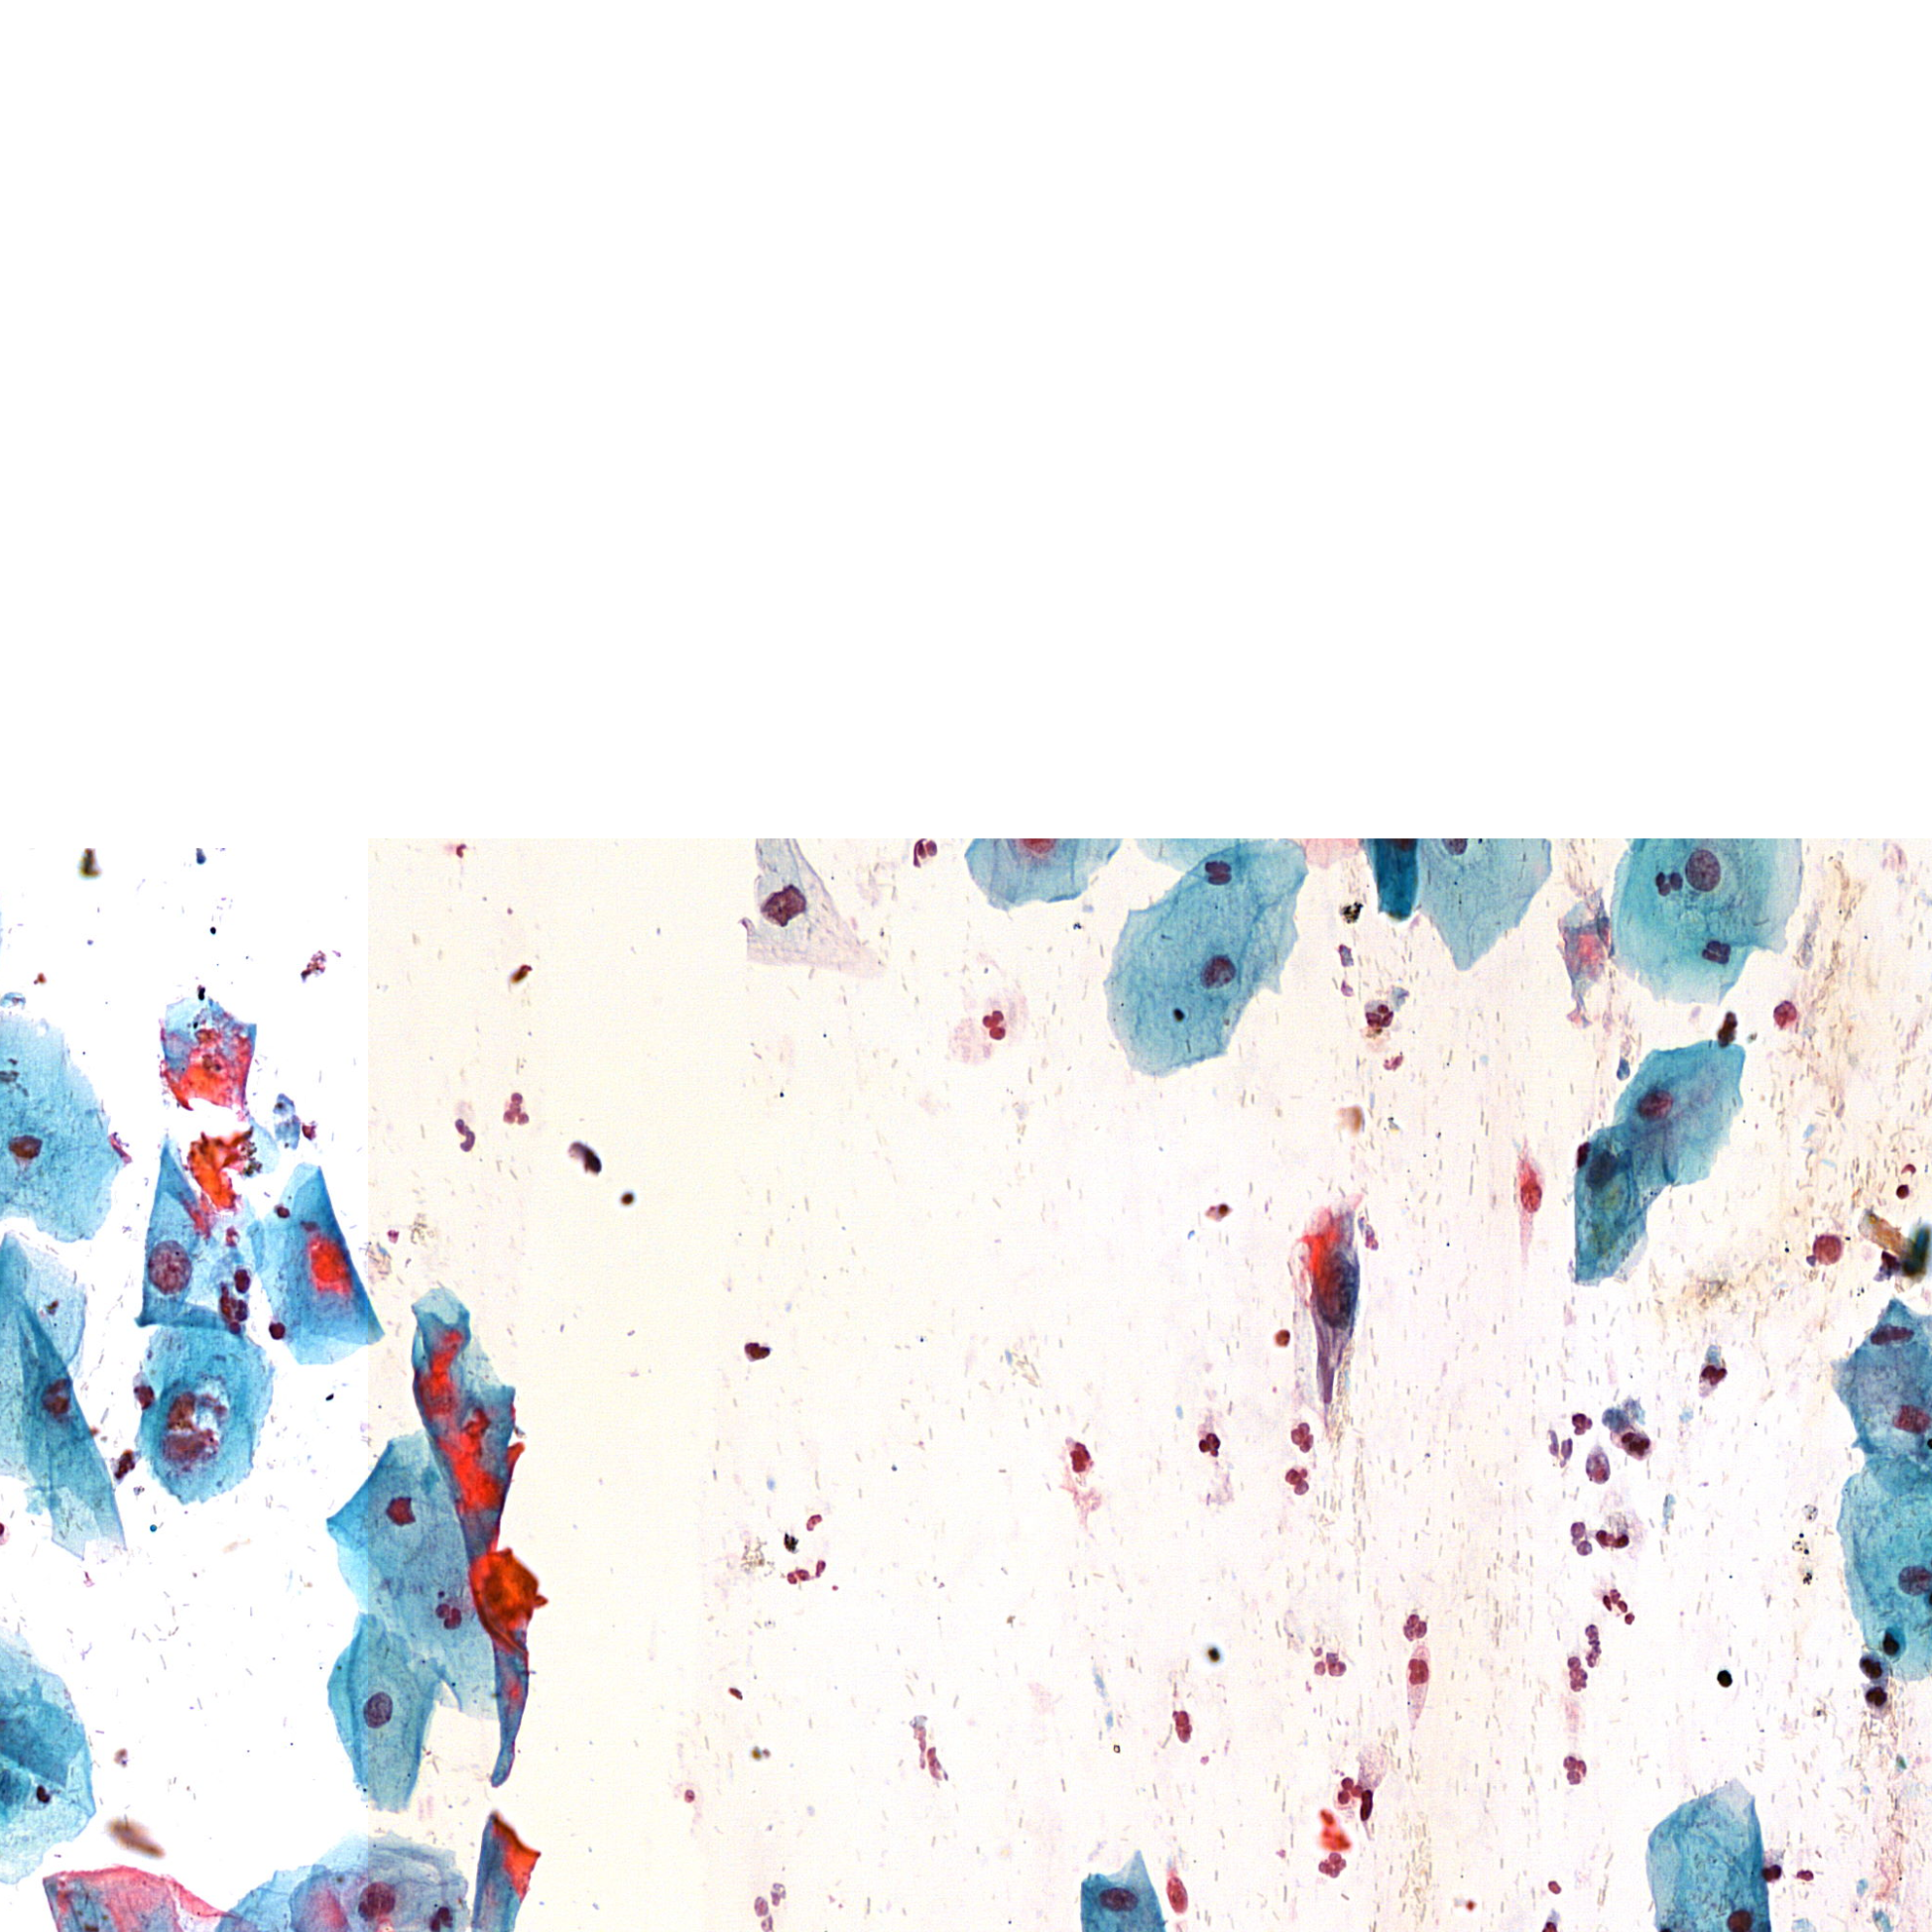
Cervical cytology (conventional smear), Papanicolaou stain.
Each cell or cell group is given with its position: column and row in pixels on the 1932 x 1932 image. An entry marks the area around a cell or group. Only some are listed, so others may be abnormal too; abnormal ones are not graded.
No epithelial abnormality (NILM): column 1700, row 911; column 1207, row 954; column 1657, row 1162; column 1888, row 1497; column 1707, row 1870; column 1123, row 1914